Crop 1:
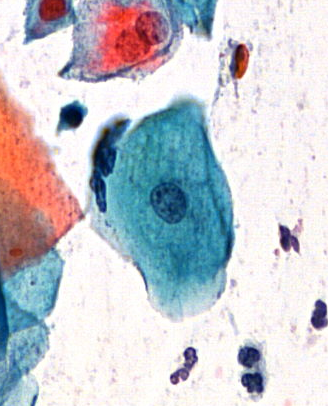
Digitized Pap smear, conventional preparation.
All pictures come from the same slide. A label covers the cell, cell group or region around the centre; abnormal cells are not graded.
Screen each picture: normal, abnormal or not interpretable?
Read as abnormal epithelial cells.
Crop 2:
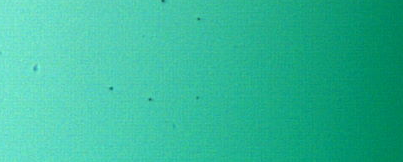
Interpretation: unsuitable for assessment.
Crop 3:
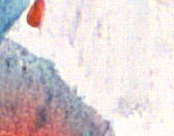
Seen here: unsuitable for assessment.
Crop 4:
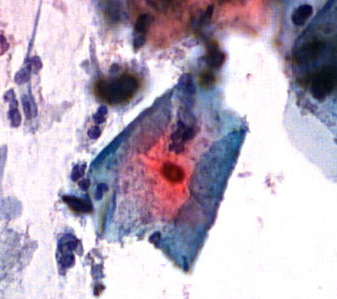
Interpretation: normal cells (NILM).